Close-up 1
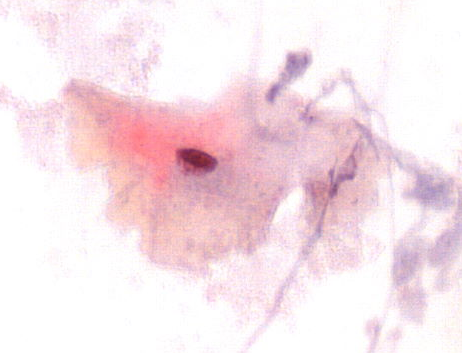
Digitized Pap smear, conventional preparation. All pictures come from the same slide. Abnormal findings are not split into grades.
Screening result: normal, NILM
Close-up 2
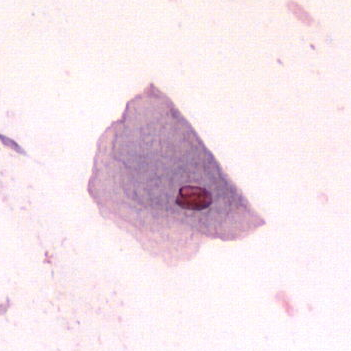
Screening result: normal, NILM
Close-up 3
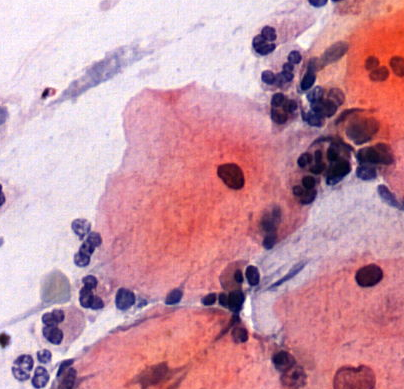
Screening result: normal, NILM
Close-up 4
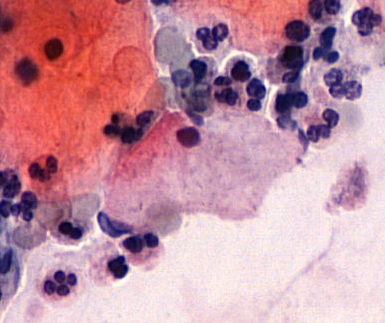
Screening result: normal, NILM
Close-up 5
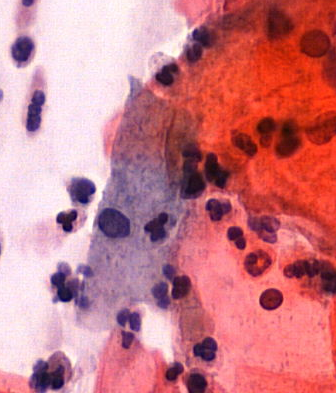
Screening result: normal, NILM
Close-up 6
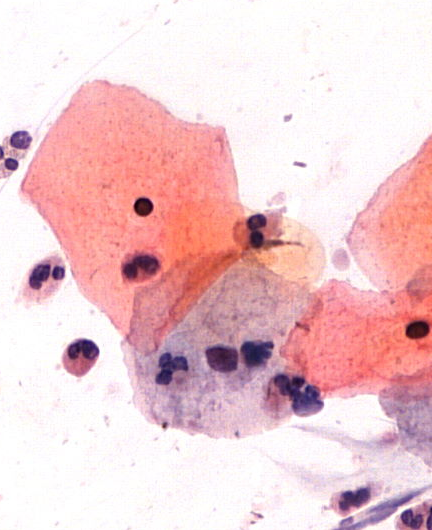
Screening result: normal, NILM